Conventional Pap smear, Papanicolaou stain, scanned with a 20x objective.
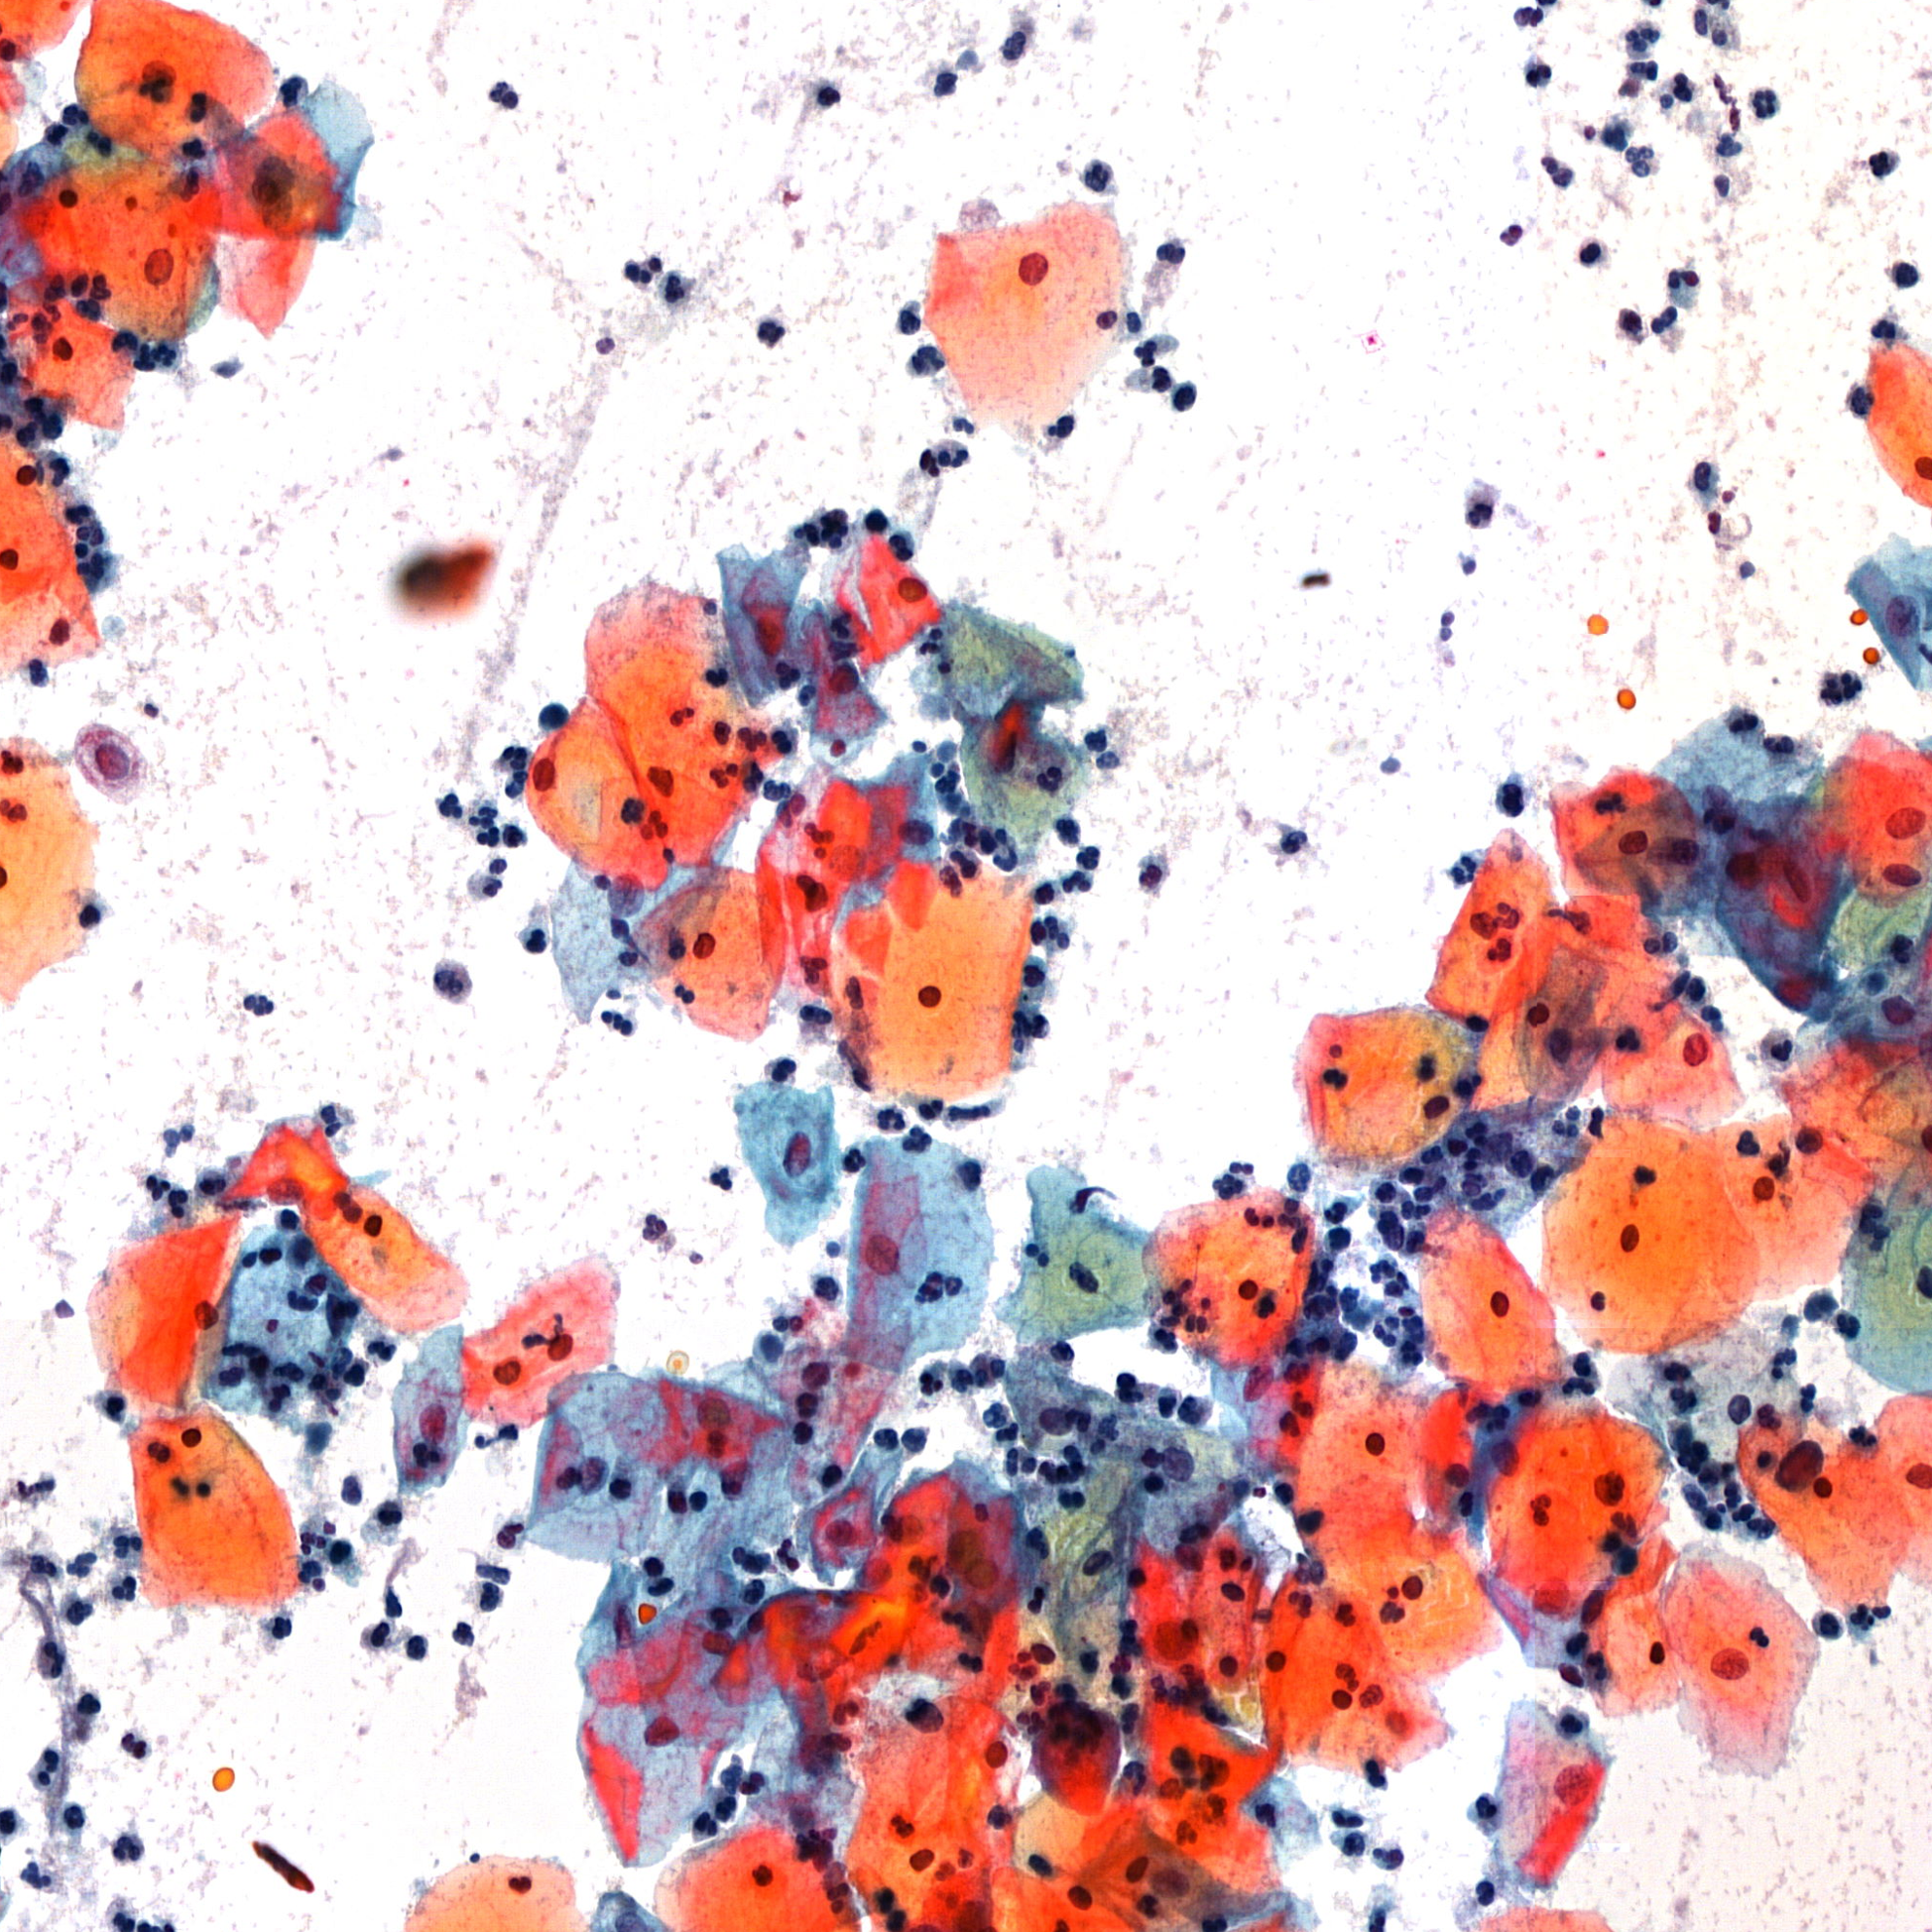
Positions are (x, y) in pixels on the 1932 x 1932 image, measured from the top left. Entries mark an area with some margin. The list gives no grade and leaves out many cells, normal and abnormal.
- (1897, 610): normal cells (NILM)
- (1001, 694): normal cells (NILM)
- (636, 929): normal cells (NILM)
- (1572, 1032): normal cells (NILM)
- (1100, 1257): normal cells (NILM)
- (1893, 1269): normal cells (NILM)
- (279, 1318): normal cells (NILM)
- (670, 1706): normal cells (NILM)
- (1215, 1900): normal cells (NILM)